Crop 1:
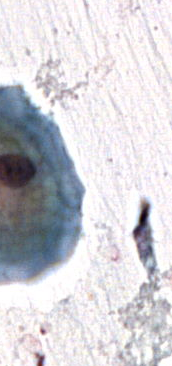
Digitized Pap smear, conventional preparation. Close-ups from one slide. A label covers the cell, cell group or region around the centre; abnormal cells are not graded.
Interpretation: unsuitable for assessment.
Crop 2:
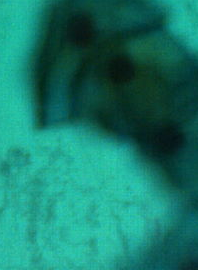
Read as unsuitable for assessment.
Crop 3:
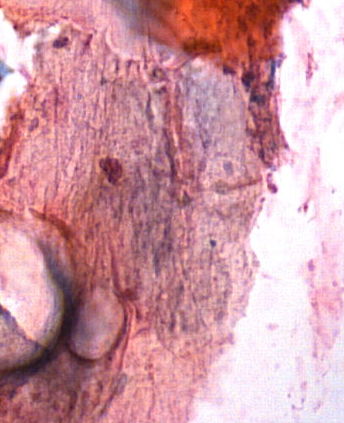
Seen here: unsuitable for assessment.
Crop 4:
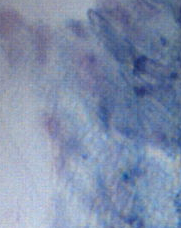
Unsuitable for assessment.
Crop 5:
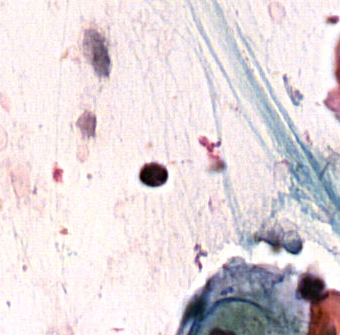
Seen here: unsuitable for assessment.